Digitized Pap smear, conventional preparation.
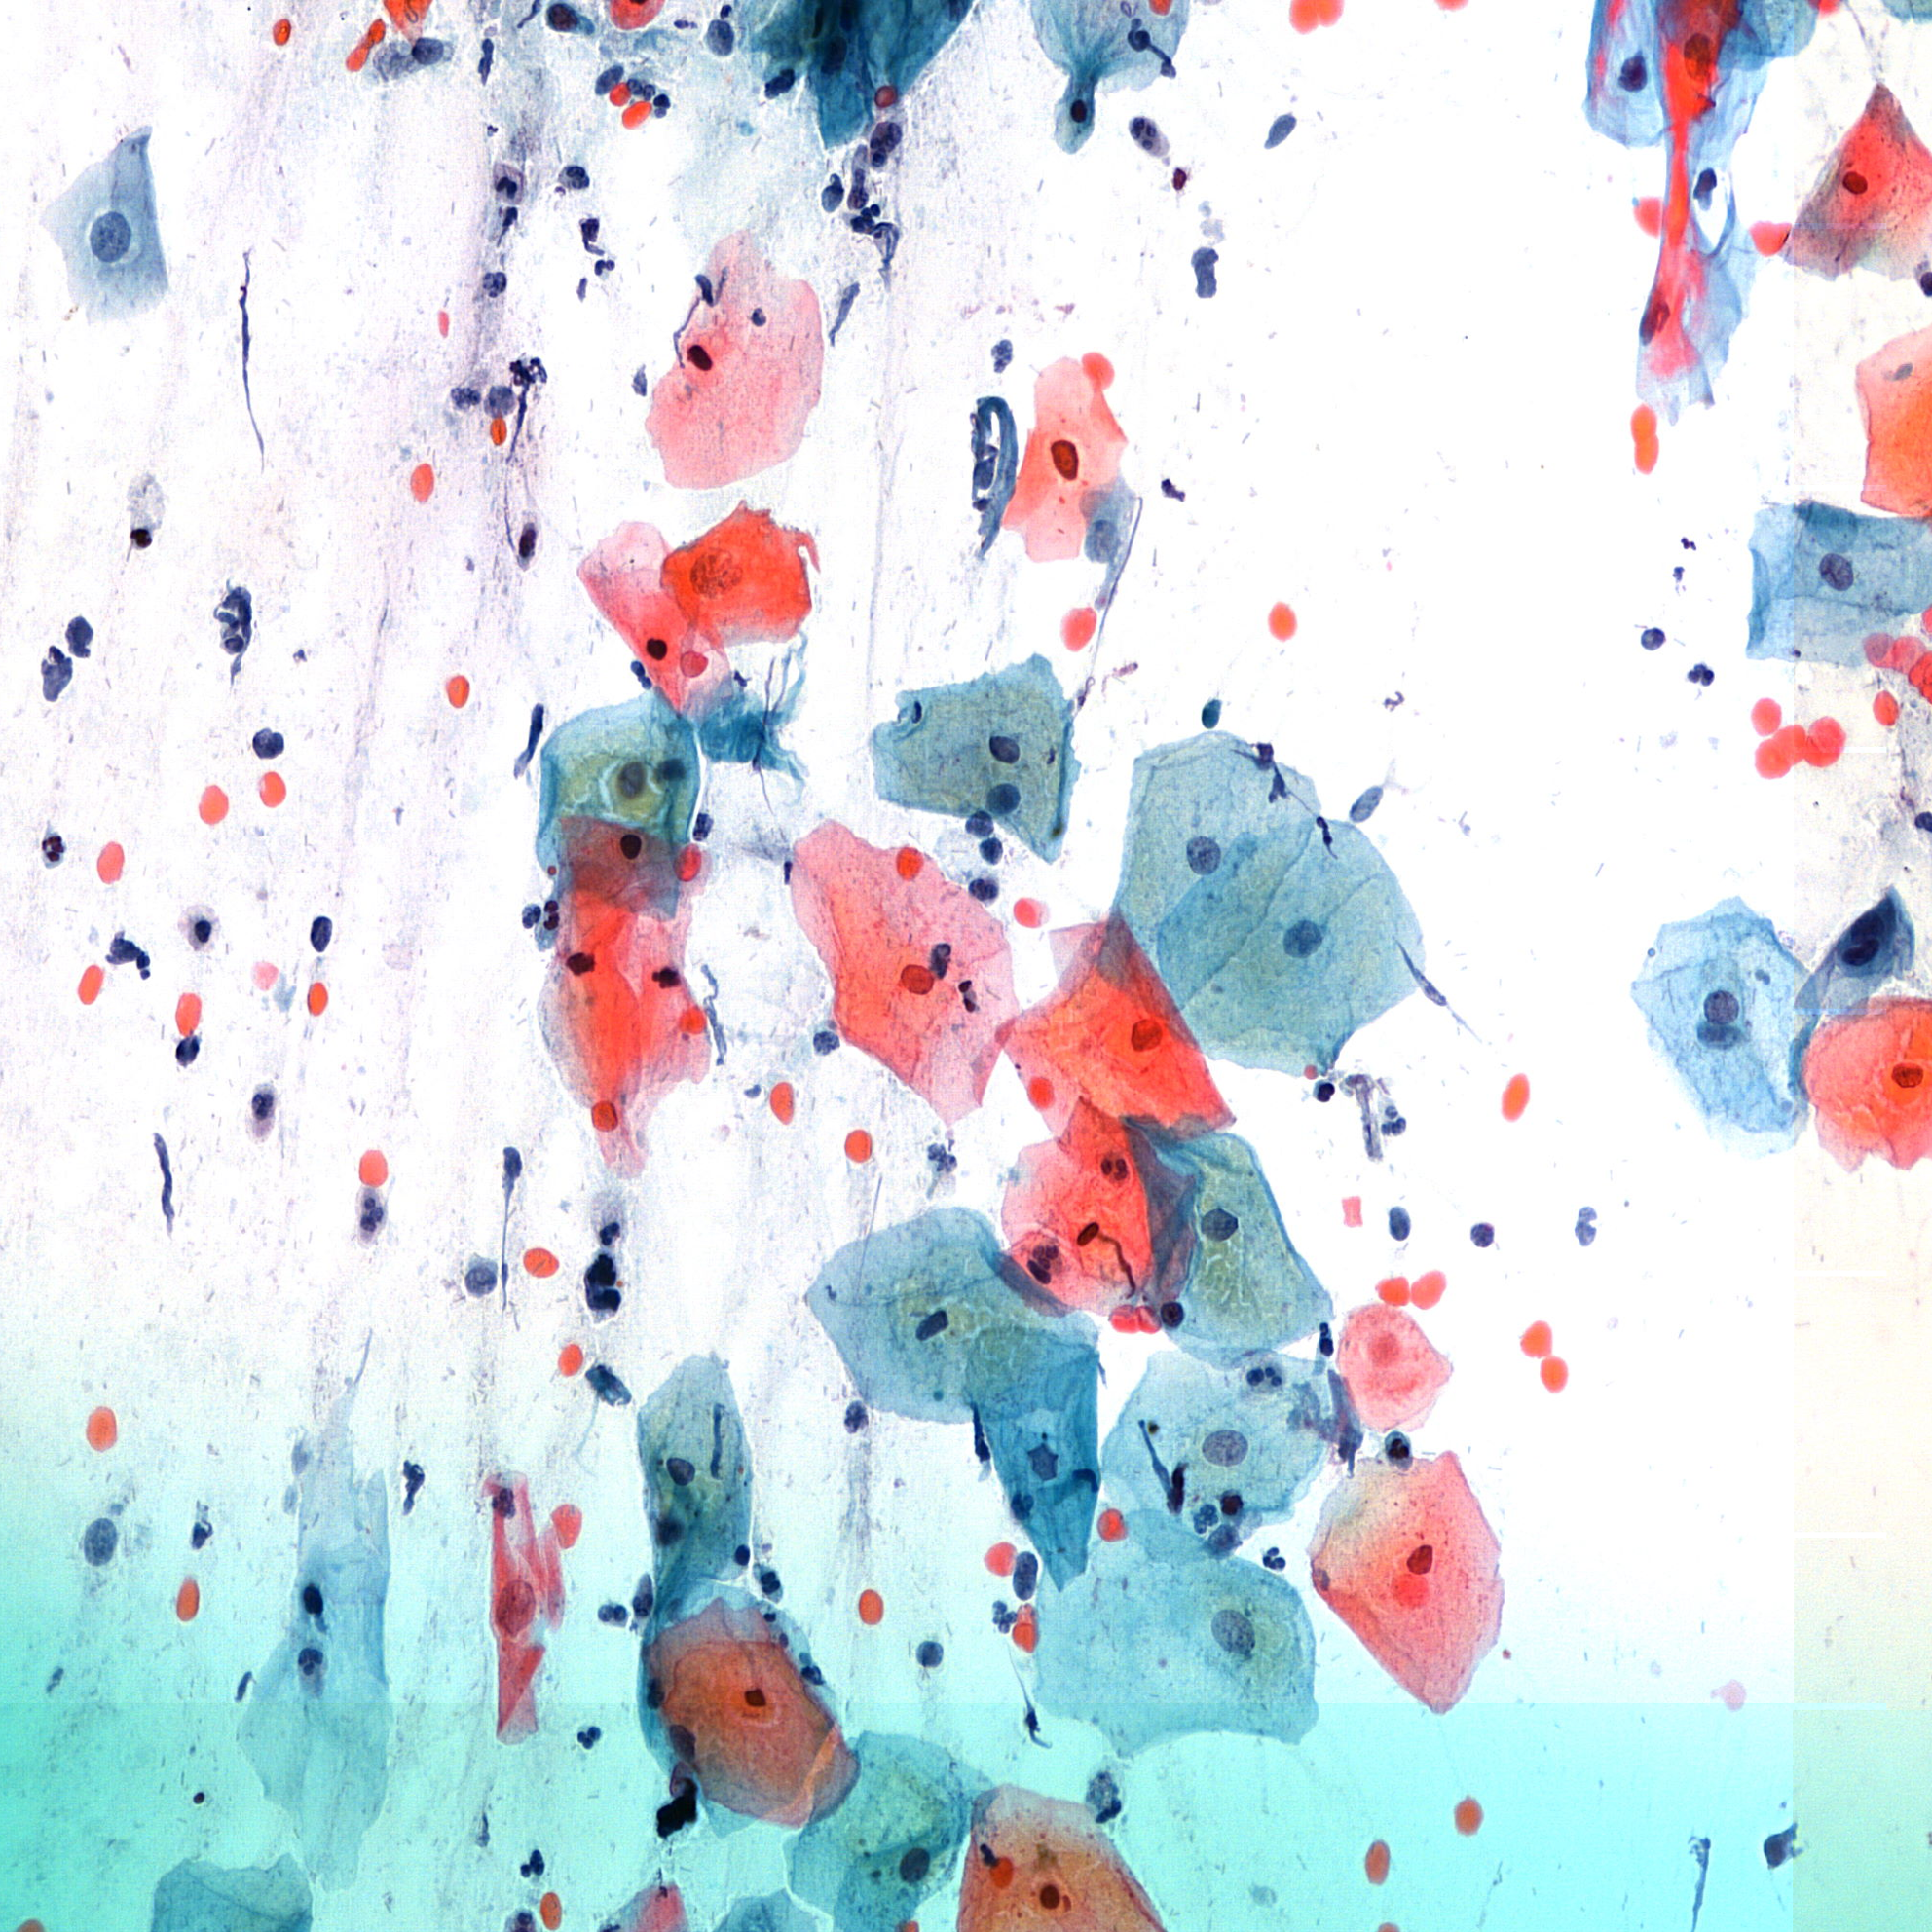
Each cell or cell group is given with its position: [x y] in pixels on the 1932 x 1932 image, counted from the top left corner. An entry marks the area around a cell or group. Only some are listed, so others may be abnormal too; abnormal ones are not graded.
Normal, NILM at [738 371]
Normal, NILM at [1820 583]
Normal, NILM at [972 757]
Normal, NILM at [654 808]
Normal, NILM at [1249 906]
Normal, NILM at [905 966]
Normal, NILM at [1740 1017]
Normal, NILM at [344 1545]
Normal, NILM at [1412 1579]